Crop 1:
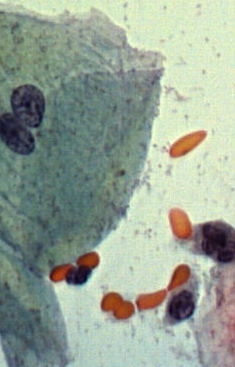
Papanicolaou-stained cervical smear.
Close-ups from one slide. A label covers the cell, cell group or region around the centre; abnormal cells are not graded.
{"screening_result": "normal cells (NILM)"}
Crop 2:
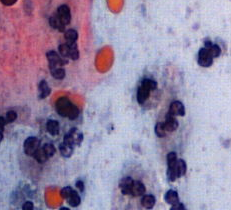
{"screening_result": "not interpretable"}
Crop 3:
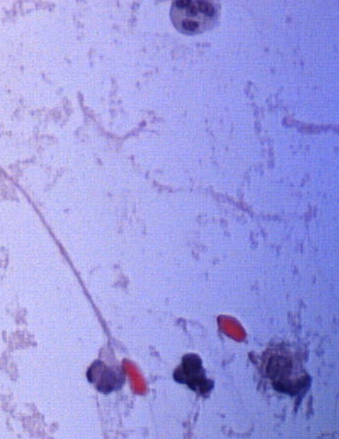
{"screening_result": "not interpretable"}
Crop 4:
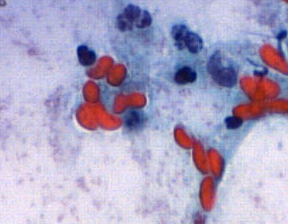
{"screening_result": "not interpretable"}
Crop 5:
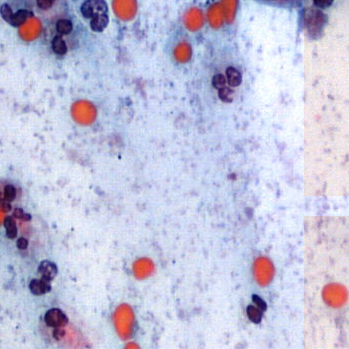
{"screening_result": "not interpretable"}